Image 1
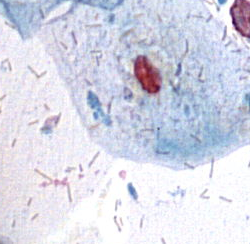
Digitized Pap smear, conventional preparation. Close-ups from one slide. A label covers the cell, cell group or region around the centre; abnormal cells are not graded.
Screening result: not suitable for evaluation
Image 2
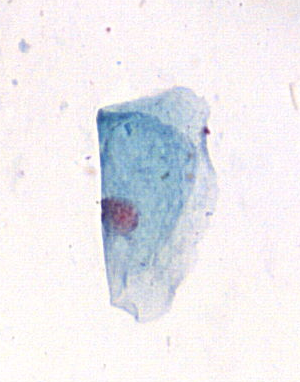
Screening result: no epithelial abnormality (NILM)
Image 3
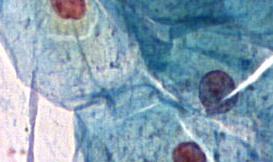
Screening result: no epithelial abnormality (NILM)
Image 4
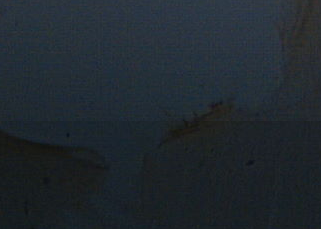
Screening result: not suitable for evaluation
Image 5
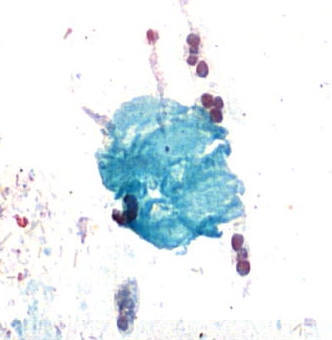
Screening result: not suitable for evaluation